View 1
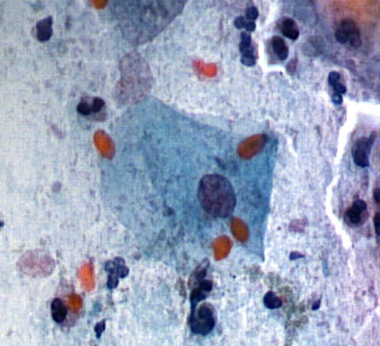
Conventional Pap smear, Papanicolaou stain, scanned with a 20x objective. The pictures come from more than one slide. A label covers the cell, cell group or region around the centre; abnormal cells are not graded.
Classified as abnormal cells (epithelial cell abnormality).
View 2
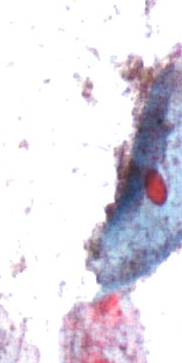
Classified as not suitable for evaluation.
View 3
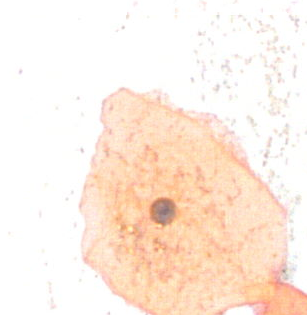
Normal cells (NILM).
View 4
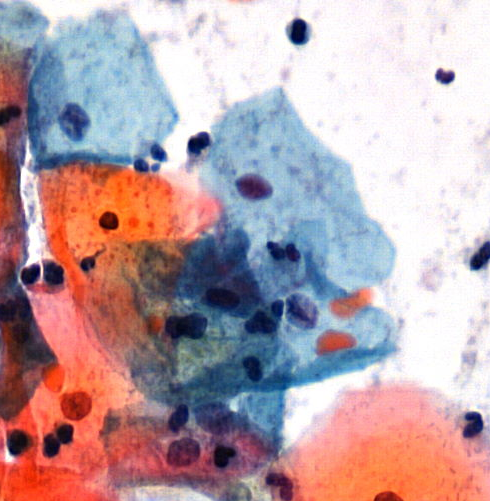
Read as normal cells (NILM).
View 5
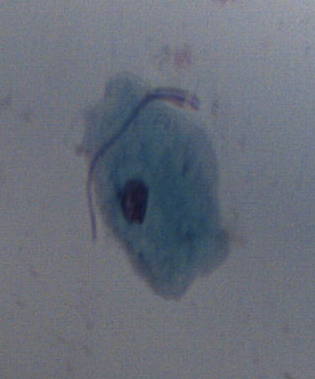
Seen here: abnormal cells (epithelial cell abnormality).
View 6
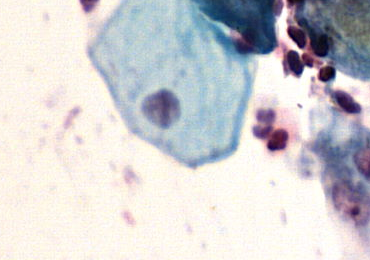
Interpretation: normal cells (NILM).